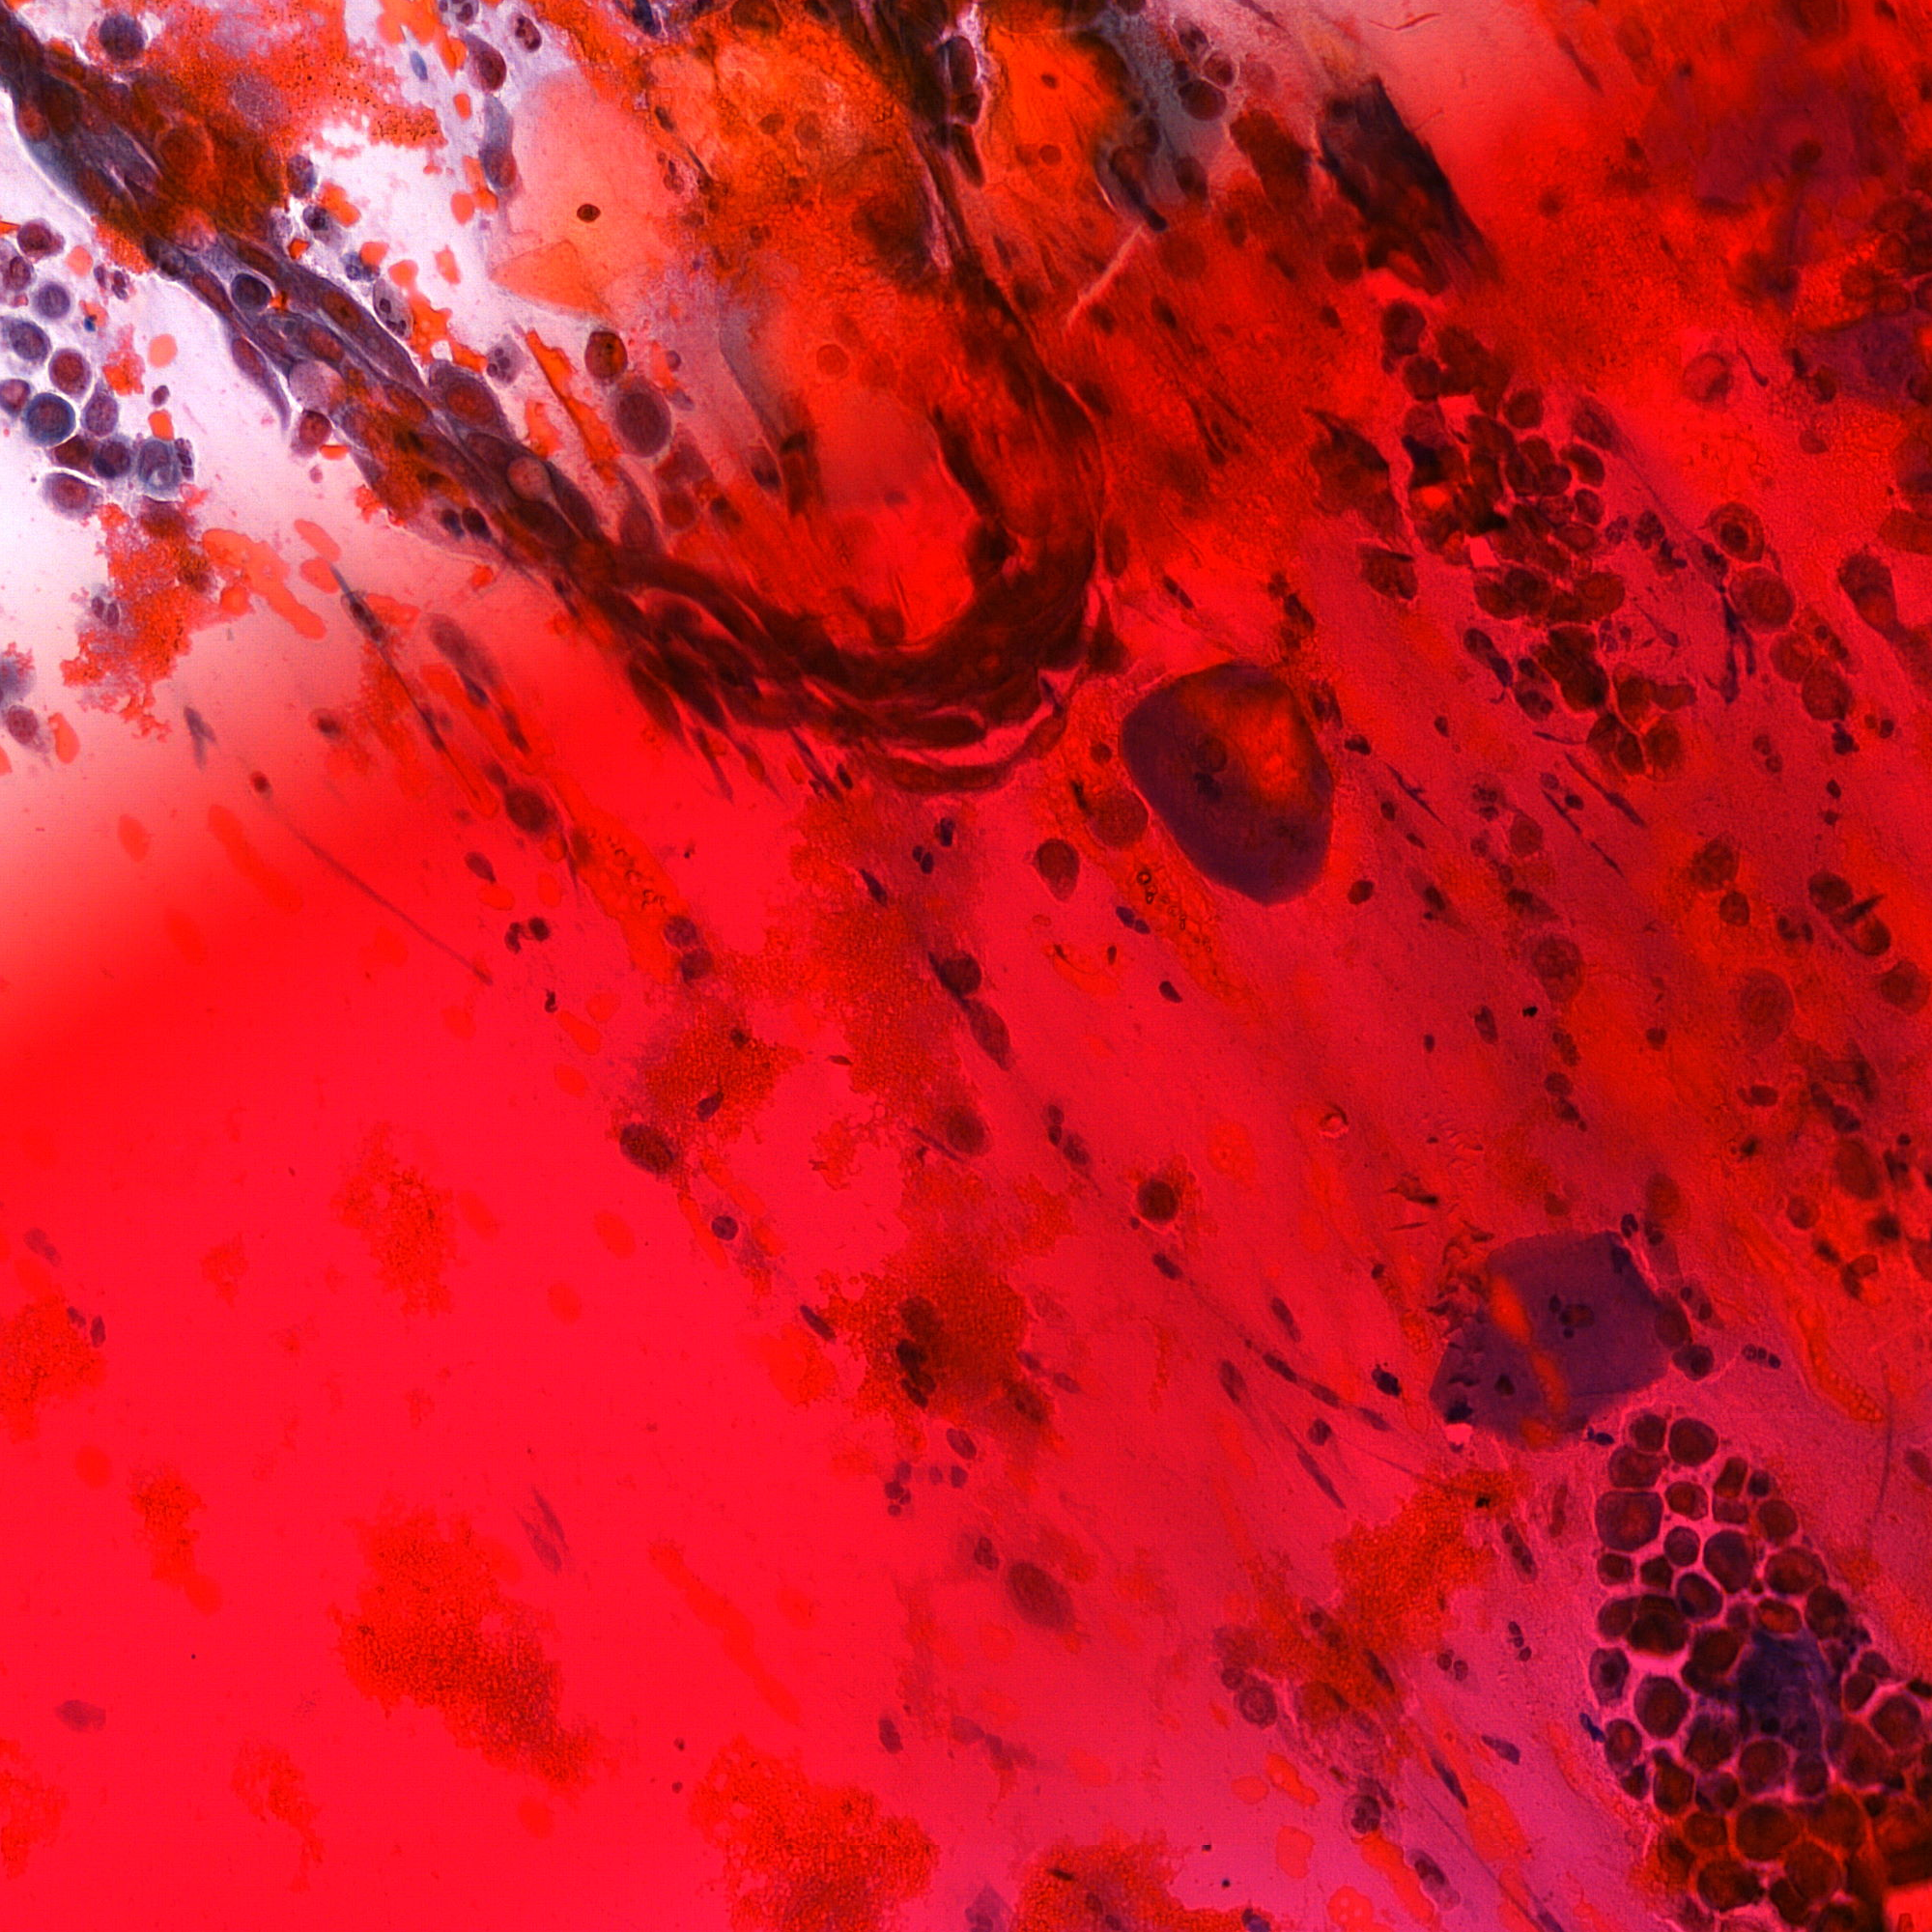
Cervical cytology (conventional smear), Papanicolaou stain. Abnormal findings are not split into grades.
{"screening_result": "not interpretable"}